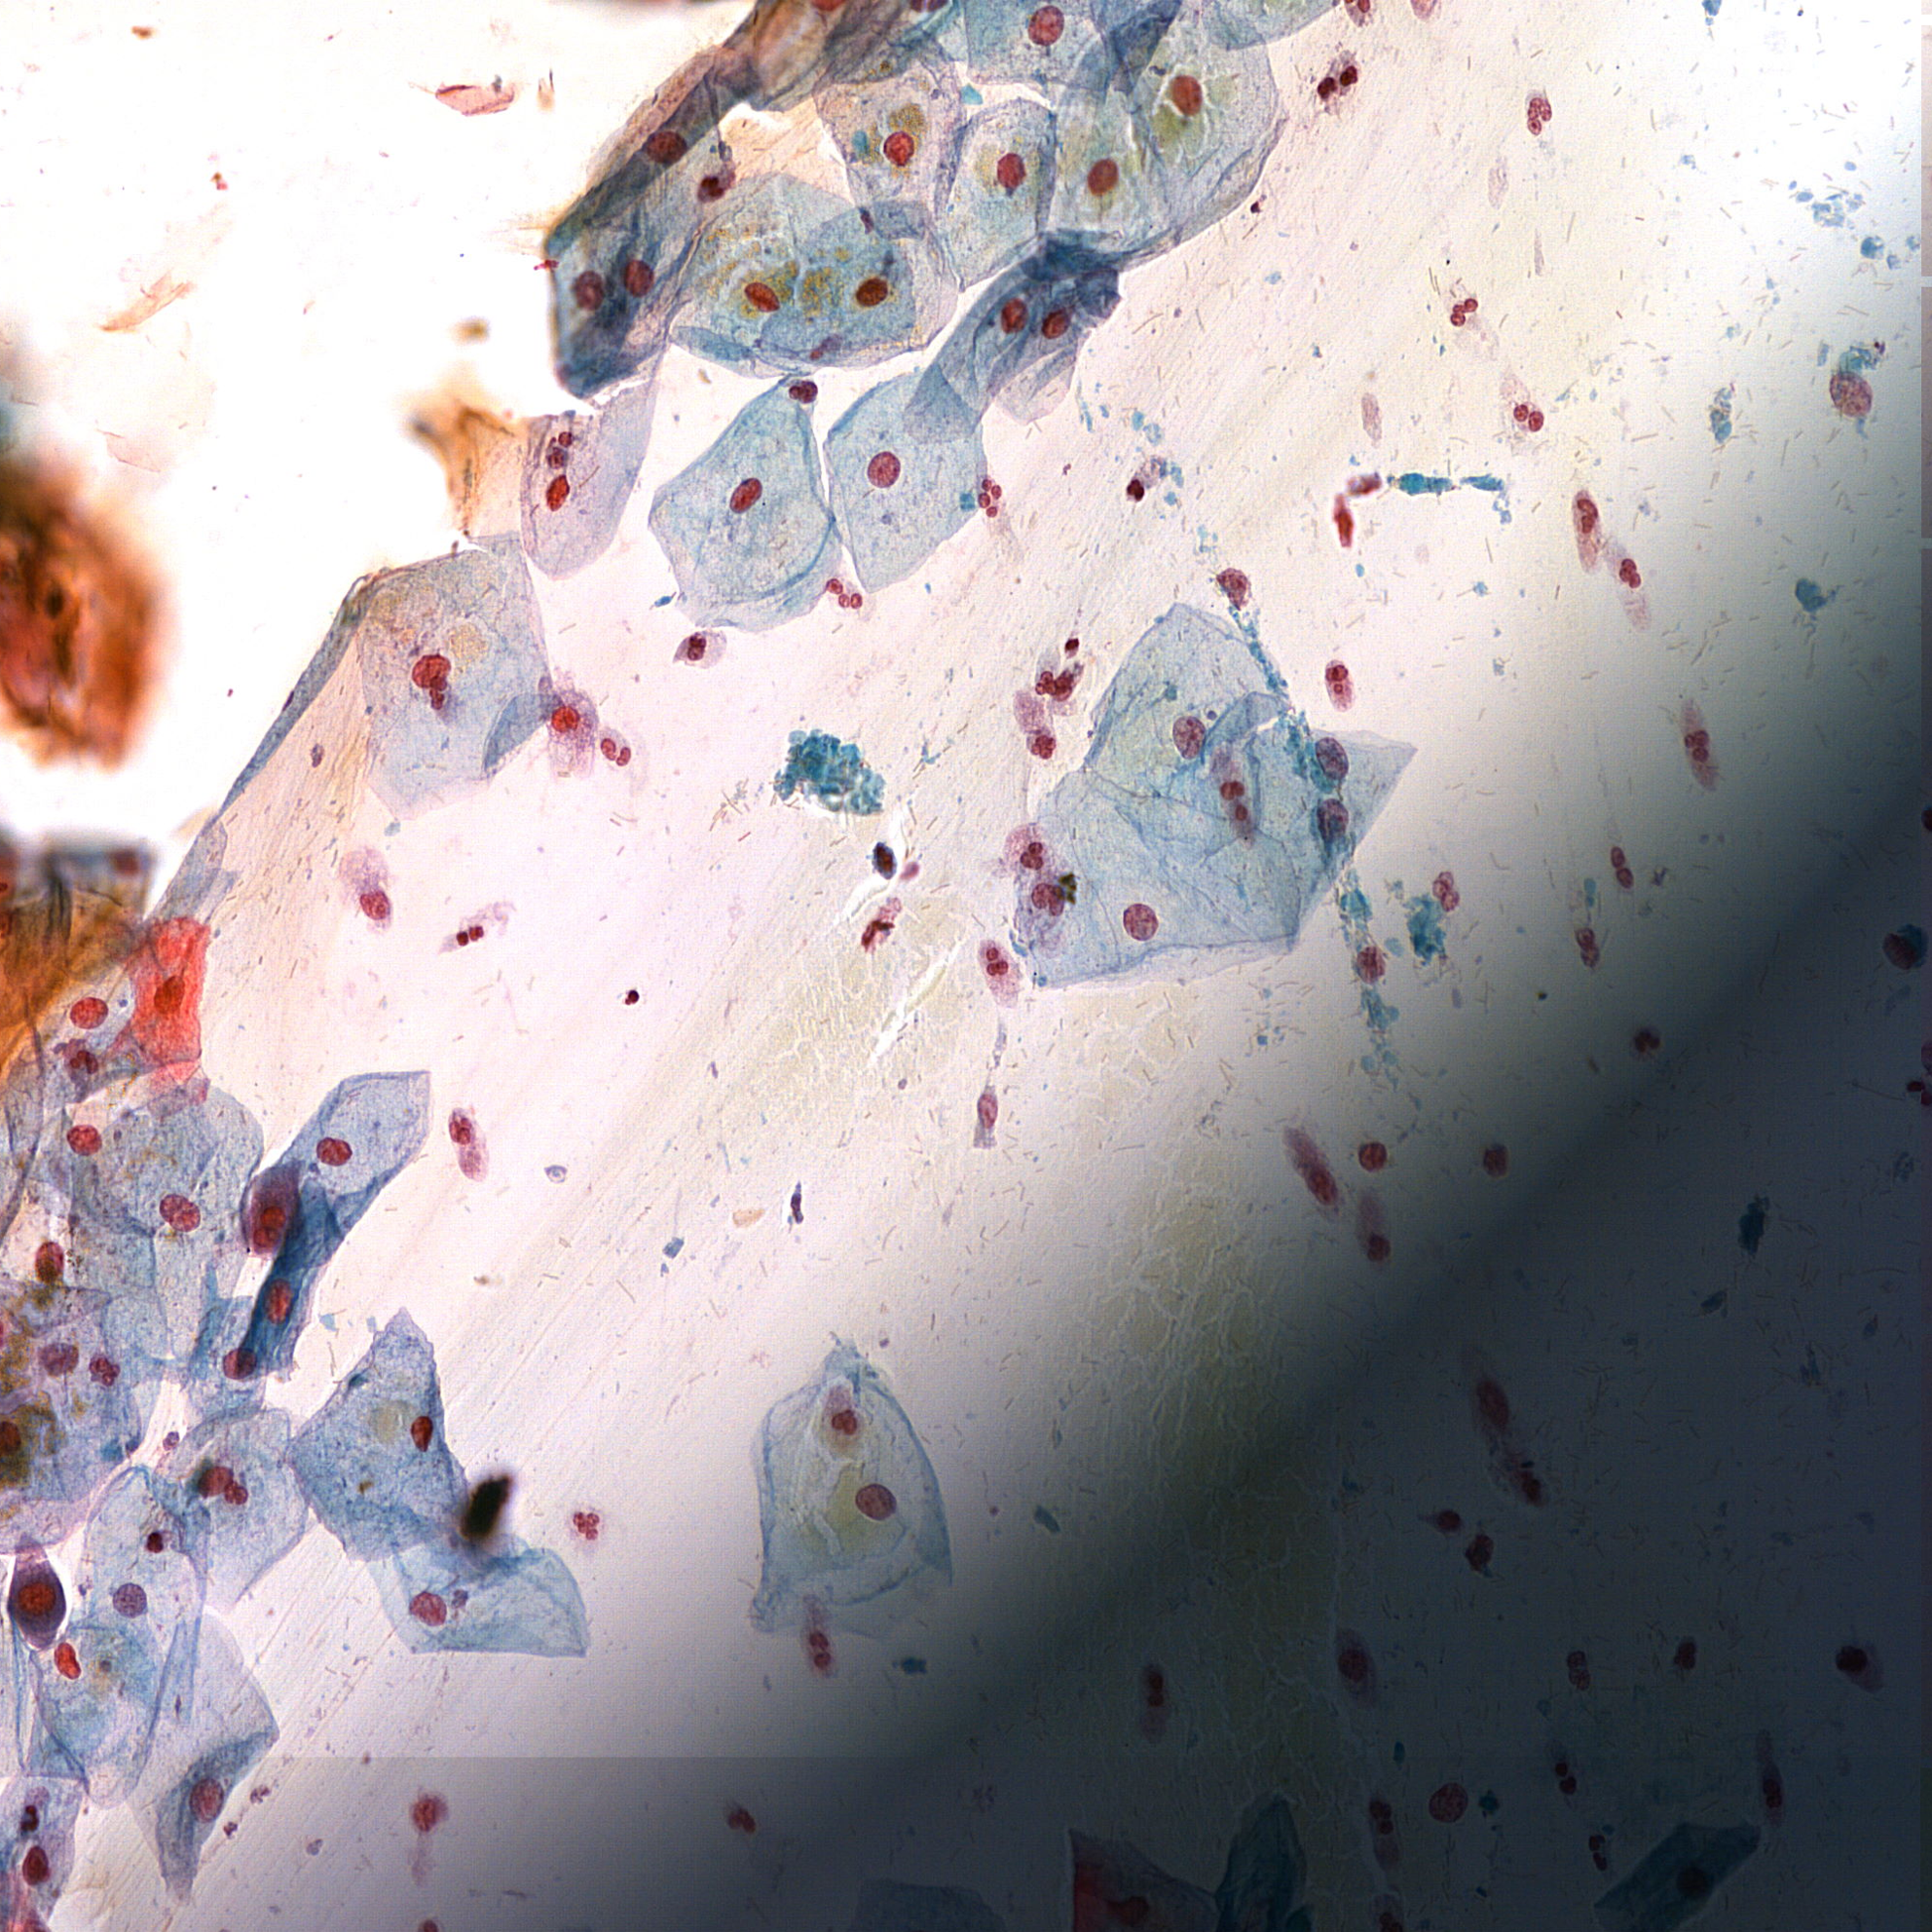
Cervical cytology (conventional smear), Papanicolaou stain.
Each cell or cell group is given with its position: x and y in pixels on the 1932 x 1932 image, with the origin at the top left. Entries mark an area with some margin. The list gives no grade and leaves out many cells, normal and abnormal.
- x=533, y=472: normal cells (NILM)
- x=390, y=1504: normal cells (NILM)
- x=507, y=1594: normal cells (NILM)